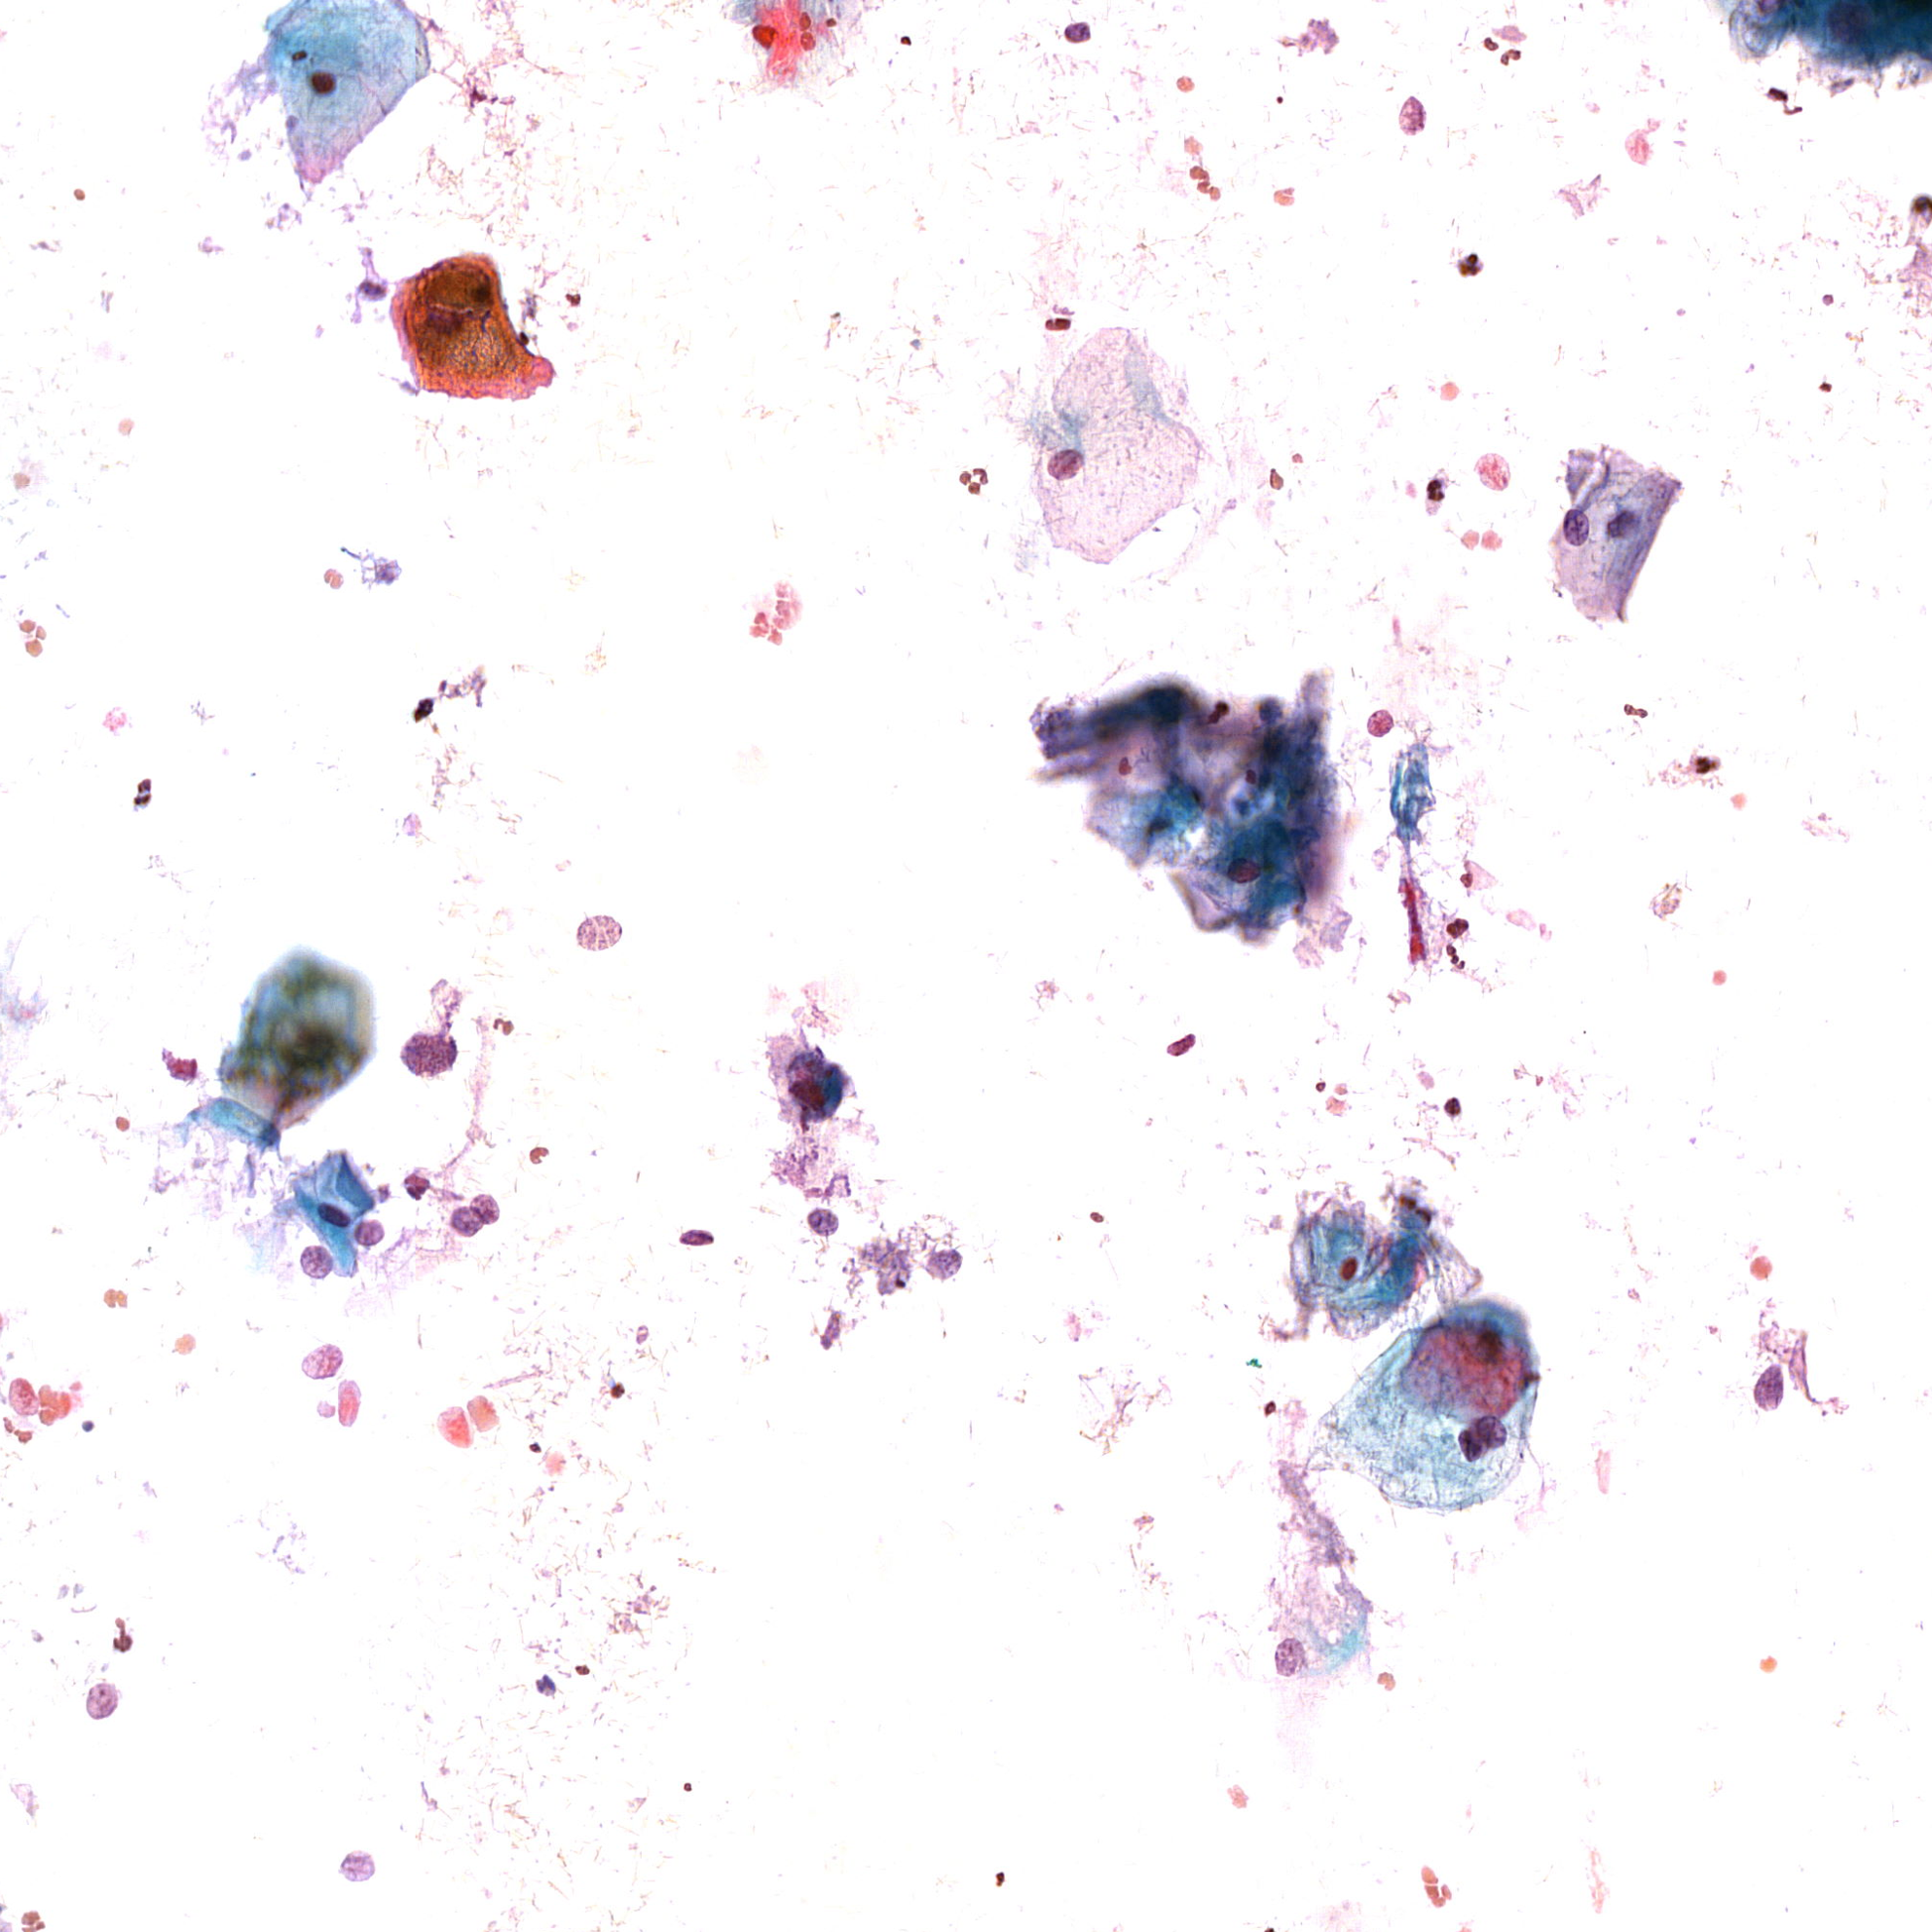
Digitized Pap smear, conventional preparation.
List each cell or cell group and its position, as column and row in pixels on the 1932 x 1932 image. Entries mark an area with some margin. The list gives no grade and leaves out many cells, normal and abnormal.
1. Negative for intraepithelial lesion or malignancy (NILM): column 348, row 104
2. Negative for intraepithelial lesion or malignancy (NILM): column 1616, row 538
3. Negative for intraepithelial lesion or malignancy (NILM): column 1369, row 1268